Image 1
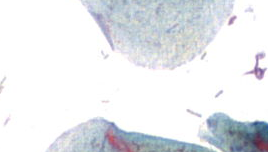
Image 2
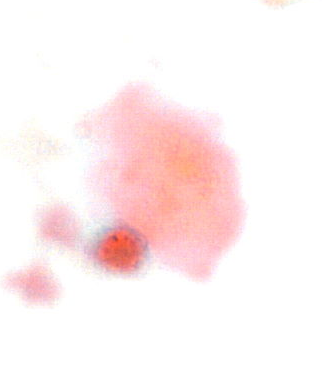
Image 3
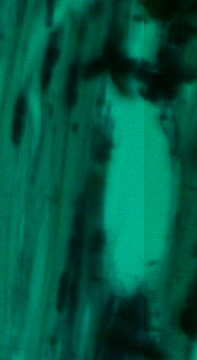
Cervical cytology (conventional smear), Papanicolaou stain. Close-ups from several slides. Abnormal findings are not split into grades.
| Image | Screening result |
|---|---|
| 1 | not interpretable |
| 2 | not interpretable |
| 3 | not interpretable |